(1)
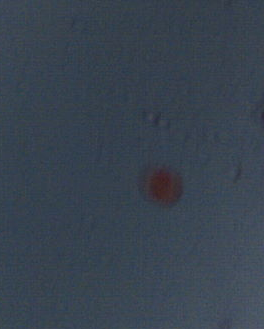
Conventional Pap smear, Papanicolaou stain, scanned with a 20x objective.
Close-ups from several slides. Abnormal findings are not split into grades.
{"screening_result": "not interpretable"}
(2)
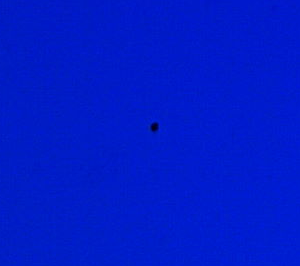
{"screening_result": "not interpretable"}
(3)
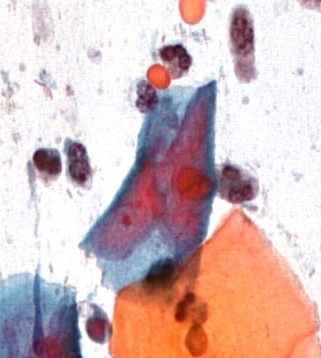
{"screening_result": "normal cells (NILM)"}
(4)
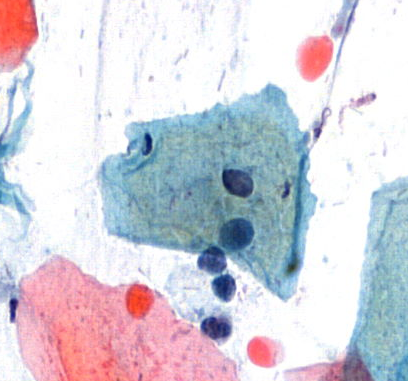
{"screening_result": "normal cells (NILM)"}